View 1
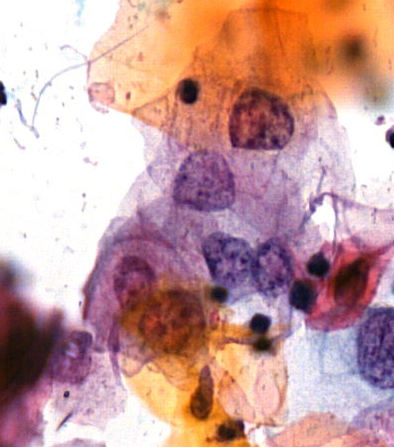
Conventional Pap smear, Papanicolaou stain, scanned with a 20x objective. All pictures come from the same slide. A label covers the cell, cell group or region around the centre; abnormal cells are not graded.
Screening result: abnormal epithelial cells
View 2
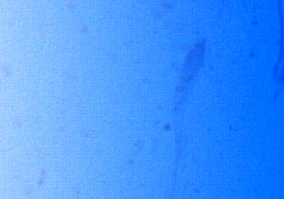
Screening result: unsuitable for assessment
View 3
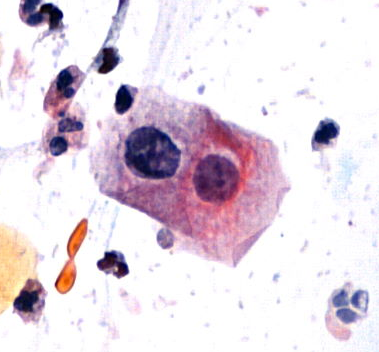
Screening result: abnormal epithelial cells
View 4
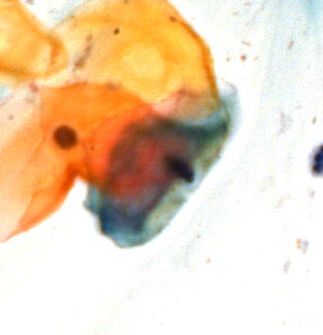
Screening result: negative for intraepithelial lesion or malignancy (NILM)
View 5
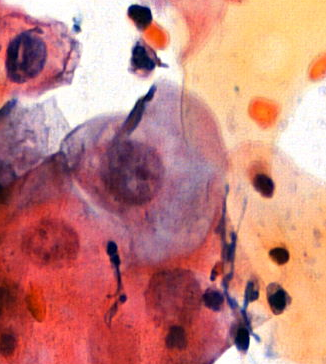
Screening result: abnormal epithelial cells
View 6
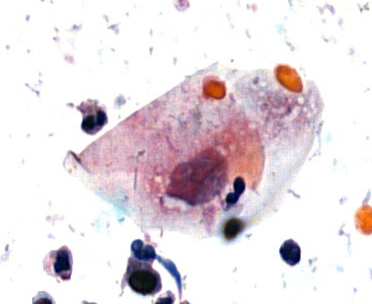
Screening result: abnormal epithelial cells